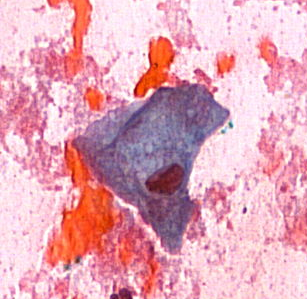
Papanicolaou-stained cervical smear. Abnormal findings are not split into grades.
Screening result: normal cells (NILM)